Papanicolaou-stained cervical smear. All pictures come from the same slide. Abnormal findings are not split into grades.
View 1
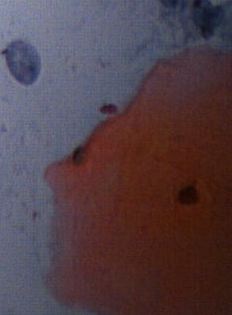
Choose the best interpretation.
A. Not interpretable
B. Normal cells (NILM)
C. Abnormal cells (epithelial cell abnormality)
A. Not interpretable
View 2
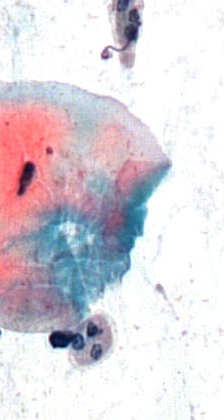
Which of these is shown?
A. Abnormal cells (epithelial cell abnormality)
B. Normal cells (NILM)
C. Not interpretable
C. Not interpretable
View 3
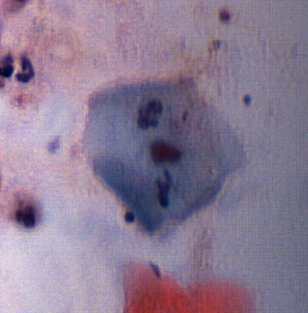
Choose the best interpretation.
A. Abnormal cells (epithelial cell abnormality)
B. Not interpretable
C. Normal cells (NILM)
B. Not interpretable